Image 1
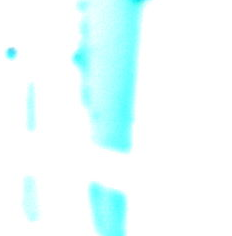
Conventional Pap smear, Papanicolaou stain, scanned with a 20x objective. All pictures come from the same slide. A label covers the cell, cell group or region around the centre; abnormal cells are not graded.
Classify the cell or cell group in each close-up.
Seen here: not interpretable.
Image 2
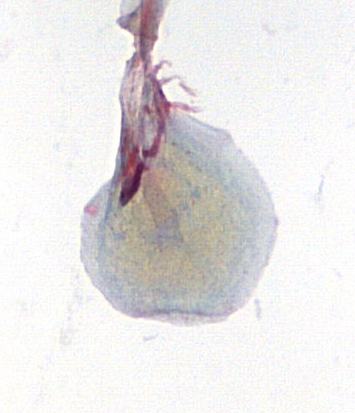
Seen here: not interpretable.
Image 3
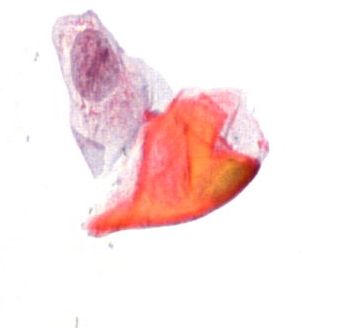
Seen here: abnormal cells (epithelial cell abnormality).
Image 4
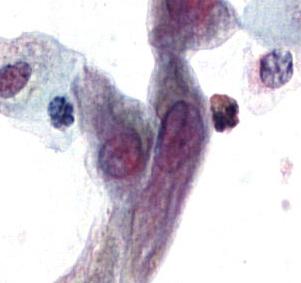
Abnormal cells (epithelial cell abnormality).
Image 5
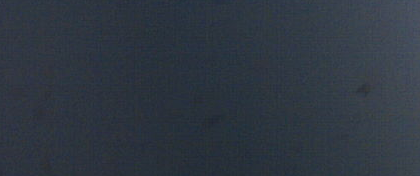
Read as not interpretable.
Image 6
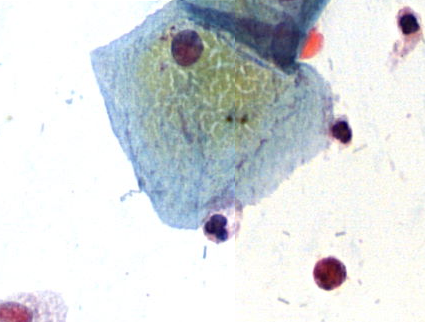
Read as not interpretable.
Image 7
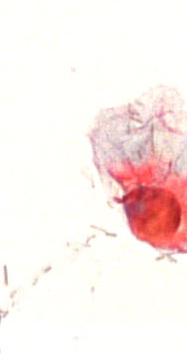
Interpretation: abnormal cells (epithelial cell abnormality).
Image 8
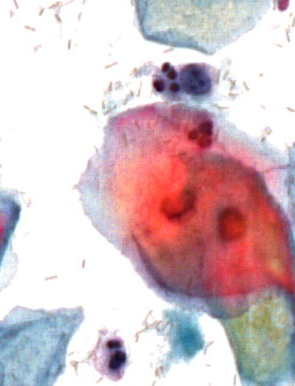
Read as not interpretable.